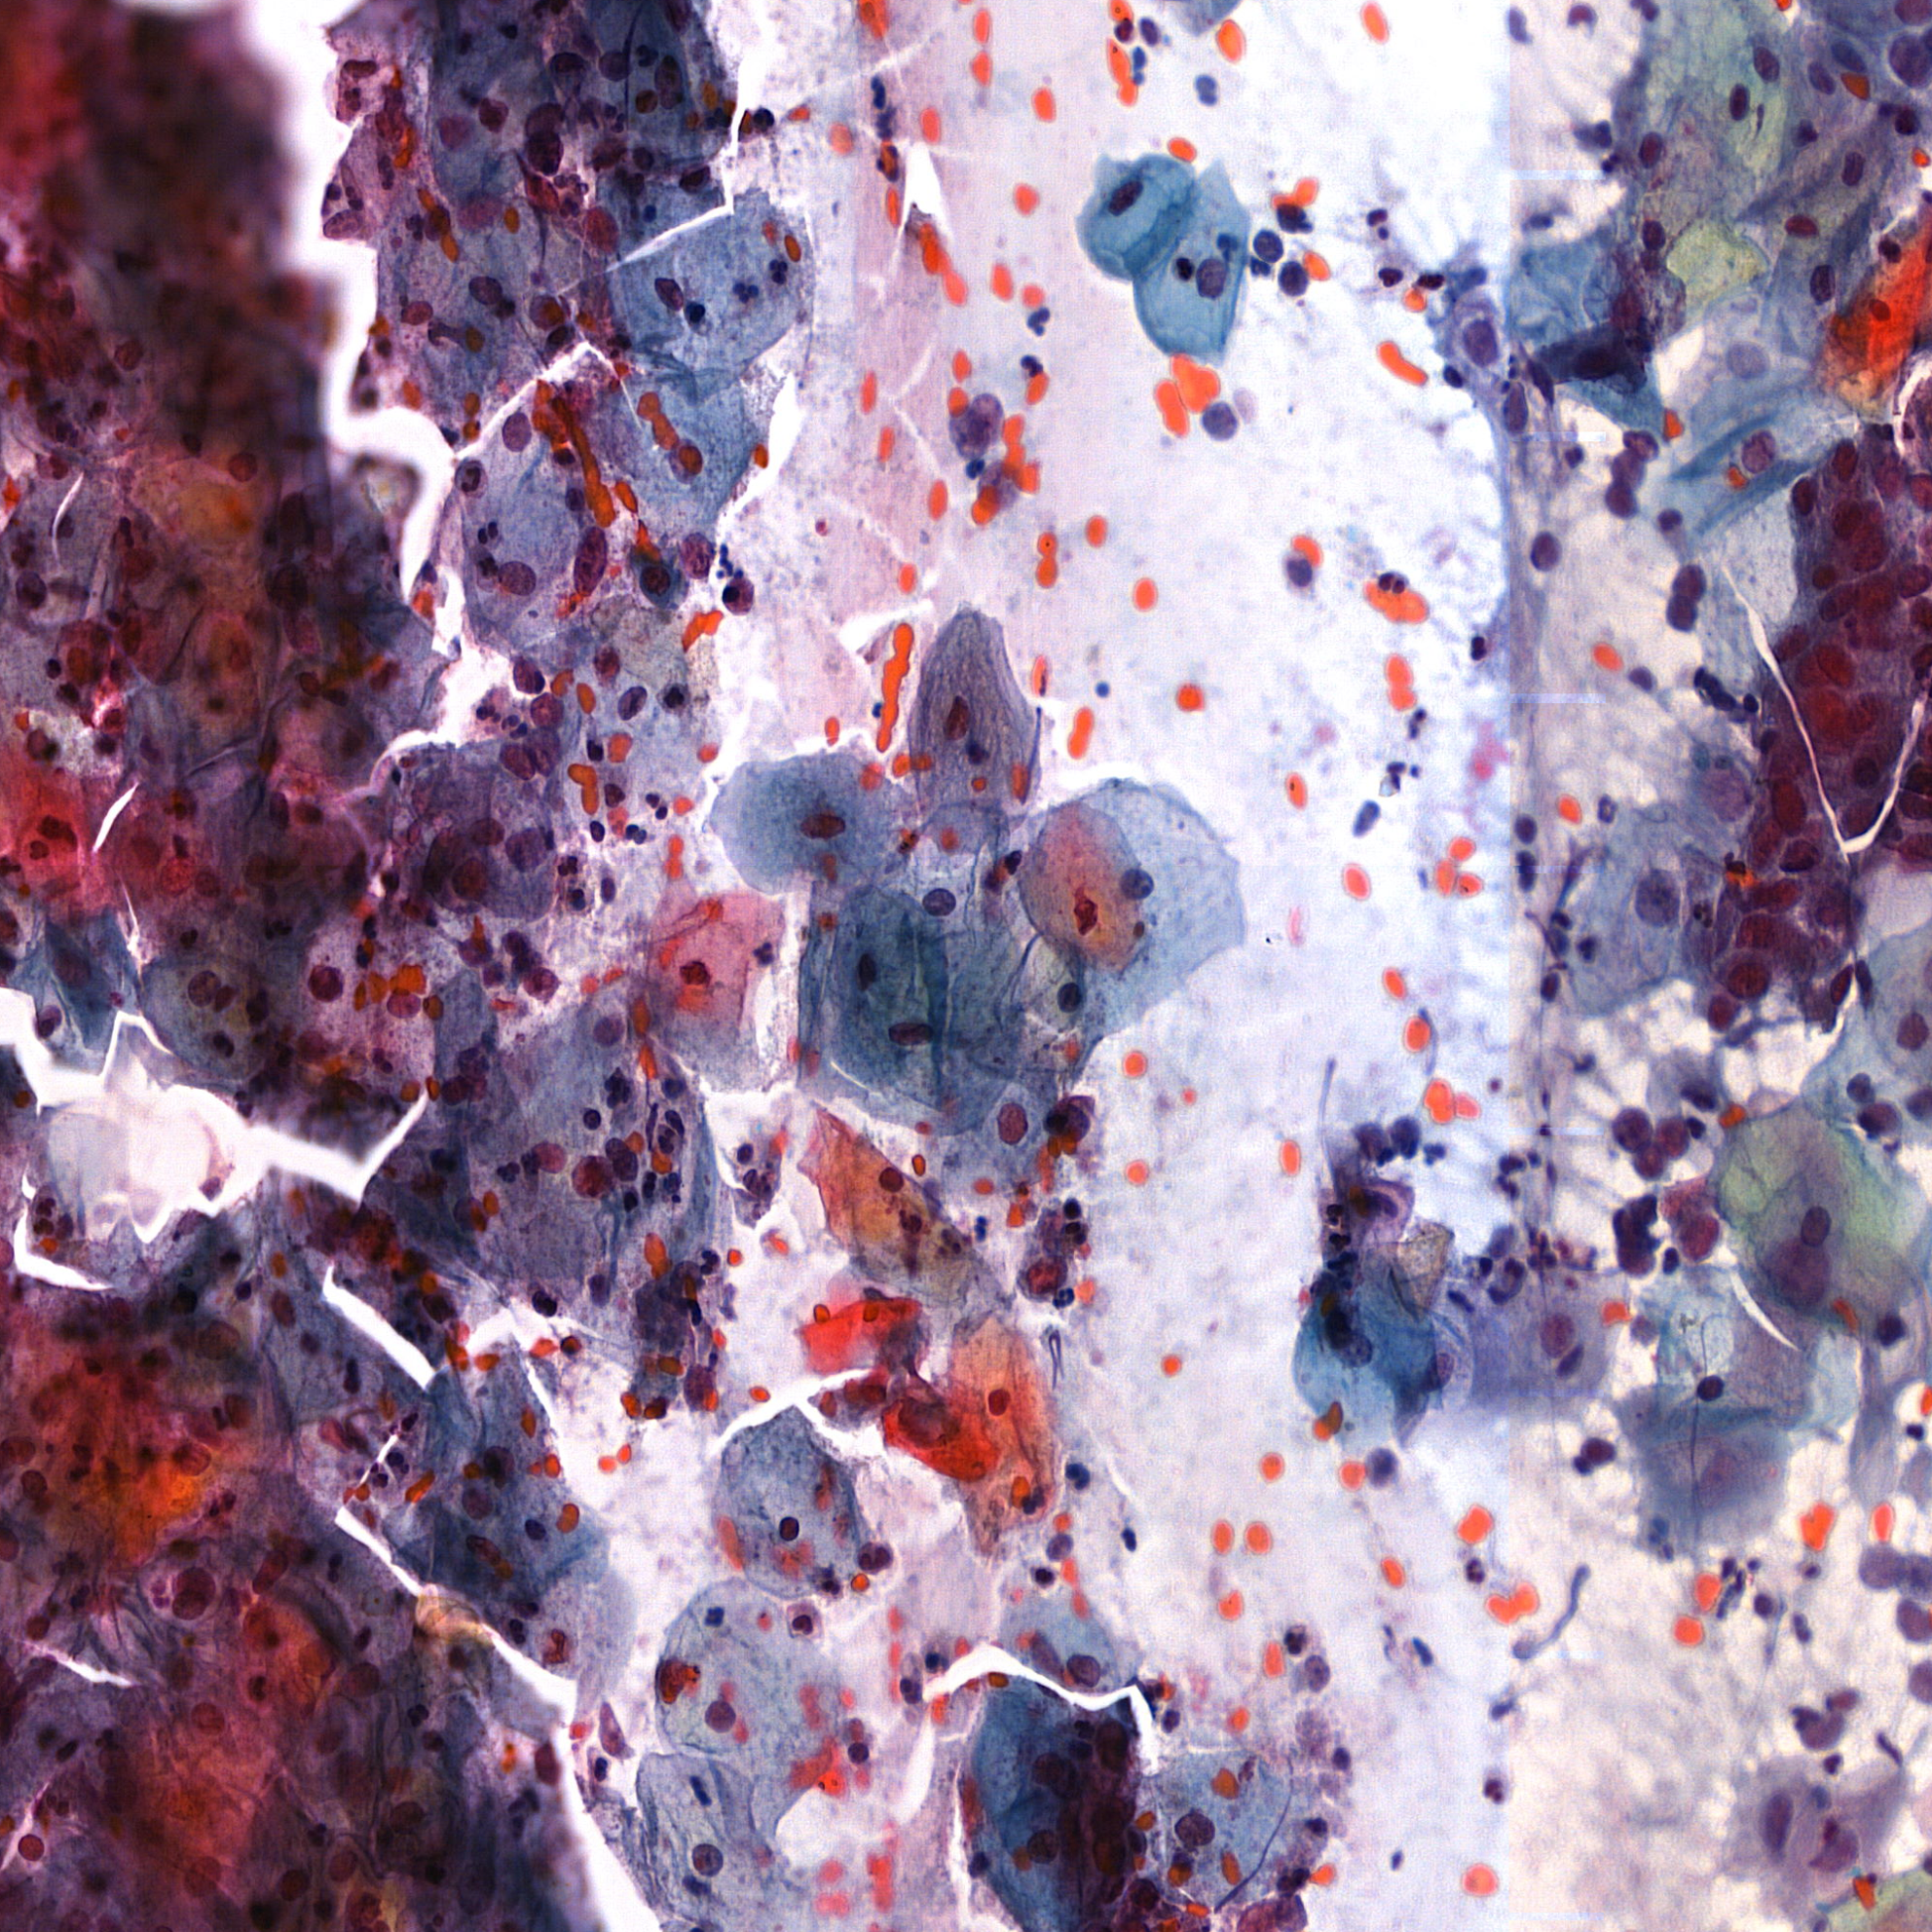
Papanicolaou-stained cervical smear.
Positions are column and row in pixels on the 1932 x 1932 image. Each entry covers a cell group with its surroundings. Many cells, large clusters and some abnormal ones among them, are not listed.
1. Normal cells (NILM): column 1849, row 34
2. Normal cells (NILM): column 1000, row 173
3. Normal cells (NILM): column 1176, row 259
4. Normal cells (NILM): column 1872, row 310
5. Normal cells (NILM): column 456, row 365
6. Normal cells (NILM): column 1728, row 444
7. Normal cells (NILM): column 370, row 679
8. Normal cells (NILM): column 1004, row 717
9. Normal cells (NILM): column 454, row 781
10. Normal cells (NILM): column 1114, row 880
11. Normal cells (NILM): column 1608, row 911
12. Normal cells (NILM): column 486, row 1061
13. Normal cells (NILM): column 1877, row 1086
14. Normal cells (NILM): column 1449, row 1335
15. Normal cells (NILM): column 1702, row 1464
16. Normal cells (NILM): column 439, row 1630
17. Normal cells (NILM): column 250, row 1651
18. Normal cells (NILM): column 1026, row 1758
19. Normal cells (NILM): column 191, row 1802
20. Normal cells (NILM): column 1295, row 1890